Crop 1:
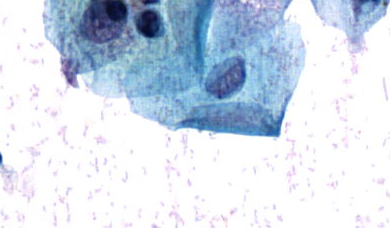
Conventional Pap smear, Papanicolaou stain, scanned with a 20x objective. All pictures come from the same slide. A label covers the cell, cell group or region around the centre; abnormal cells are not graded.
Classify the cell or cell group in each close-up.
Classified as normal, NILM.
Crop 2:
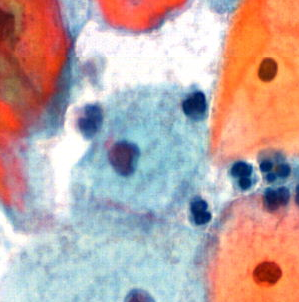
Interpretation: normal, NILM.
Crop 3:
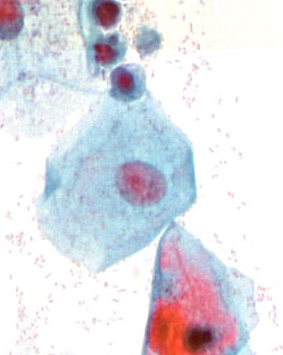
Interpretation: epithelial cell abnormality.
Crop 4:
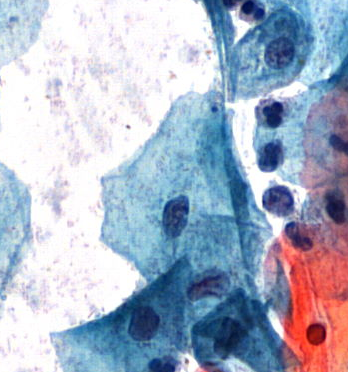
Normal, NILM.